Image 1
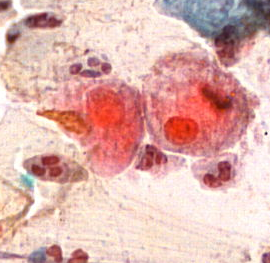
Conventional Pap smear, Papanicolaou stain, scanned with a 20x objective.
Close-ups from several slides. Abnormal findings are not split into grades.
Classified as abnormal cells (epithelial cell abnormality).
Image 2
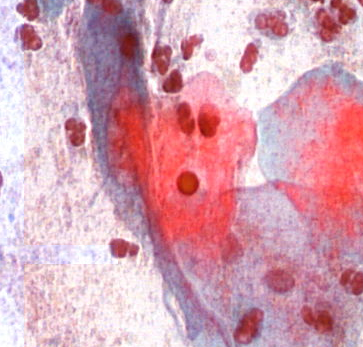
Interpretation: no epithelial abnormality (NILM).
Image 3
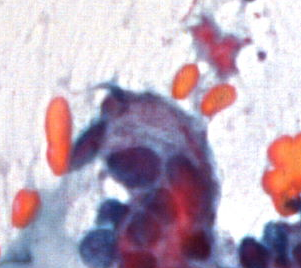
Interpretation: abnormal cells (epithelial cell abnormality).
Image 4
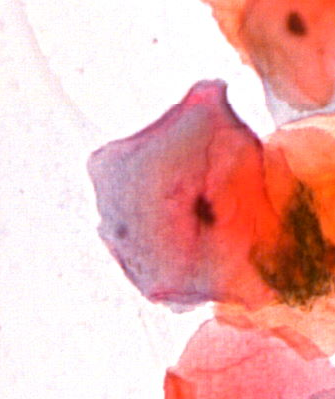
Read as not interpretable.
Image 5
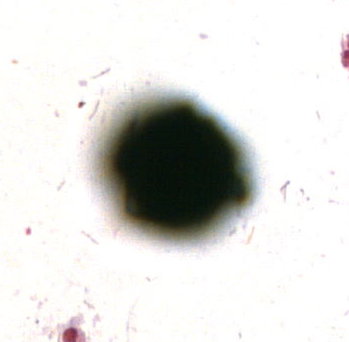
Seen here: not interpretable.
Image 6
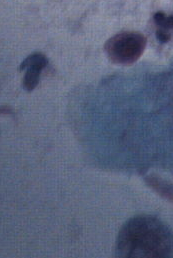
Read as not interpretable.